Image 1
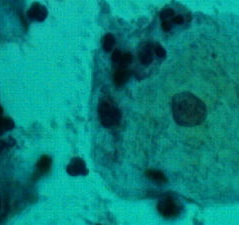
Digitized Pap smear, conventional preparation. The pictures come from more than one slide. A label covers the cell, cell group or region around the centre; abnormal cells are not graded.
Classified as no epithelial abnormality (NILM).
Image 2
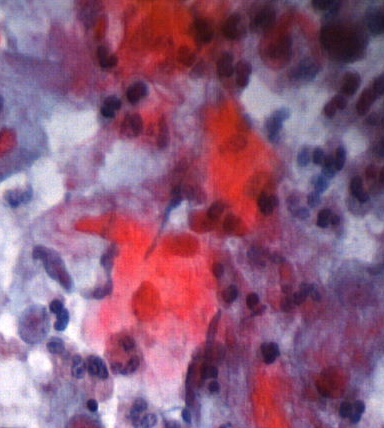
Classified as not suitable for evaluation.
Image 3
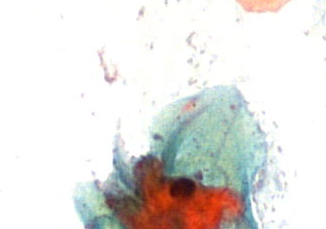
Read as not suitable for evaluation.
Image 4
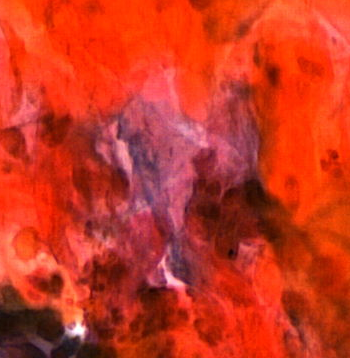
Read as not suitable for evaluation.
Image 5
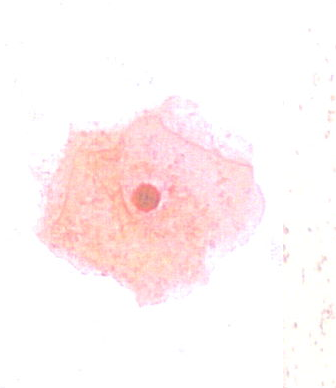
Seen here: no epithelial abnormality (NILM).
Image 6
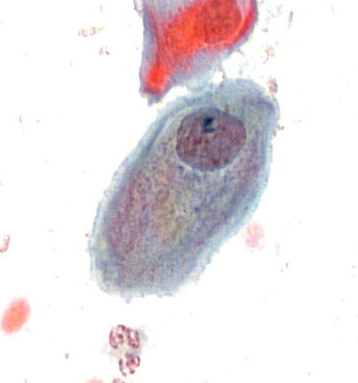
Seen here: abnormal cells (epithelial cell abnormality).
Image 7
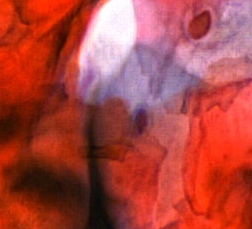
Not suitable for evaluation.
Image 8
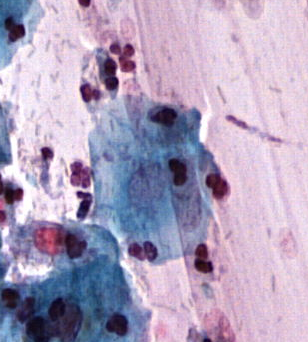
Seen here: no epithelial abnormality (NILM).